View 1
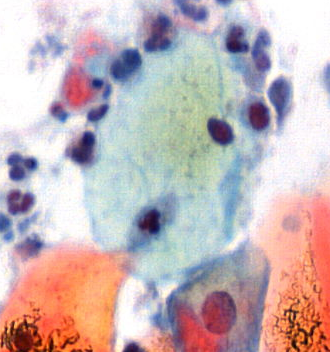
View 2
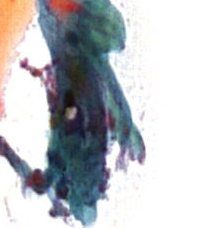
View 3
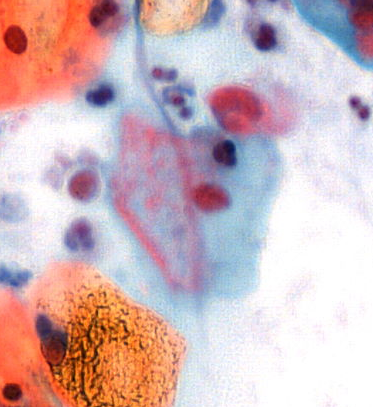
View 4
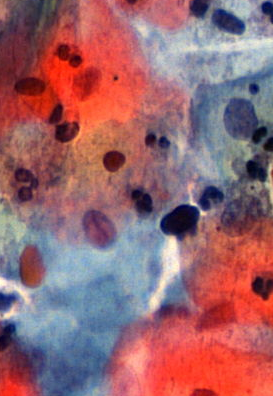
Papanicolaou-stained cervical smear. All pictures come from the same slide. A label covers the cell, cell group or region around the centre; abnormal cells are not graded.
View 1: not interpretable
View 2: not interpretable
View 3: not interpretable
View 4: normal, NILM